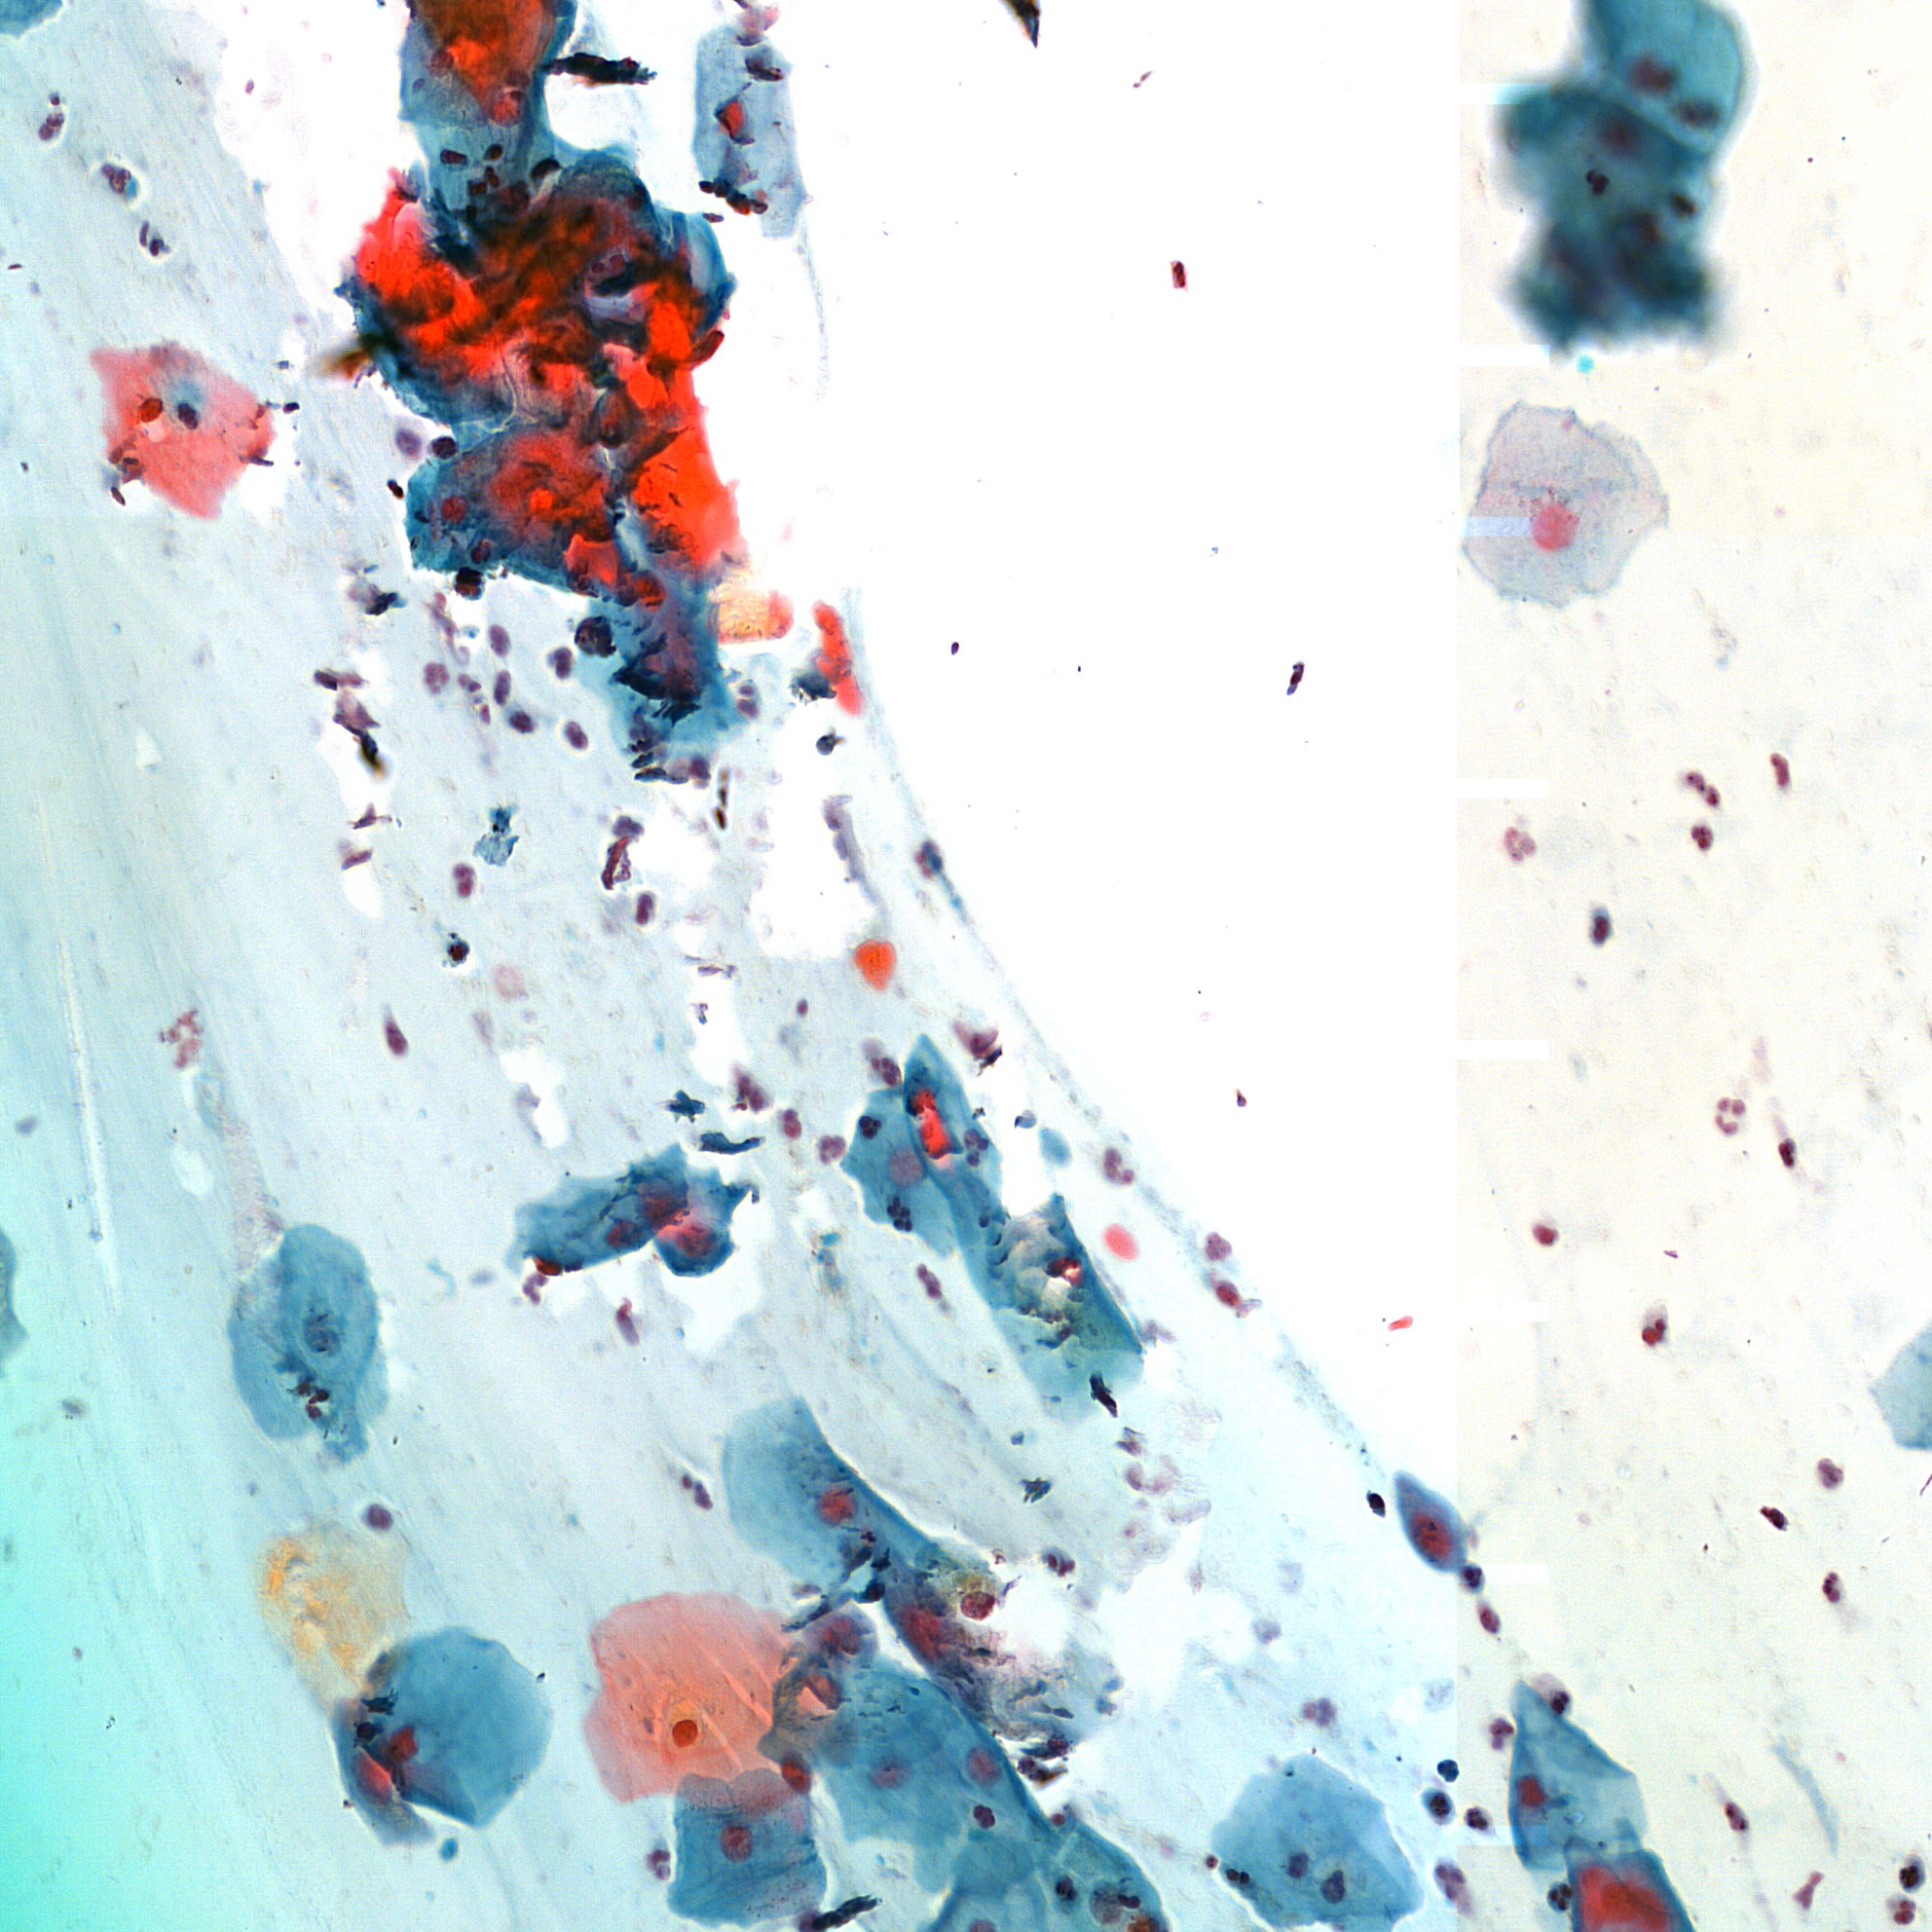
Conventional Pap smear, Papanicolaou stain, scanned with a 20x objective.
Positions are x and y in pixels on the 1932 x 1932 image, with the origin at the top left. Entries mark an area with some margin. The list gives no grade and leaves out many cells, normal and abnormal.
No epithelial abnormality (NILM): x=472, y=89; x=186, y=427; x=1315, y=1839; x=745, y=1872